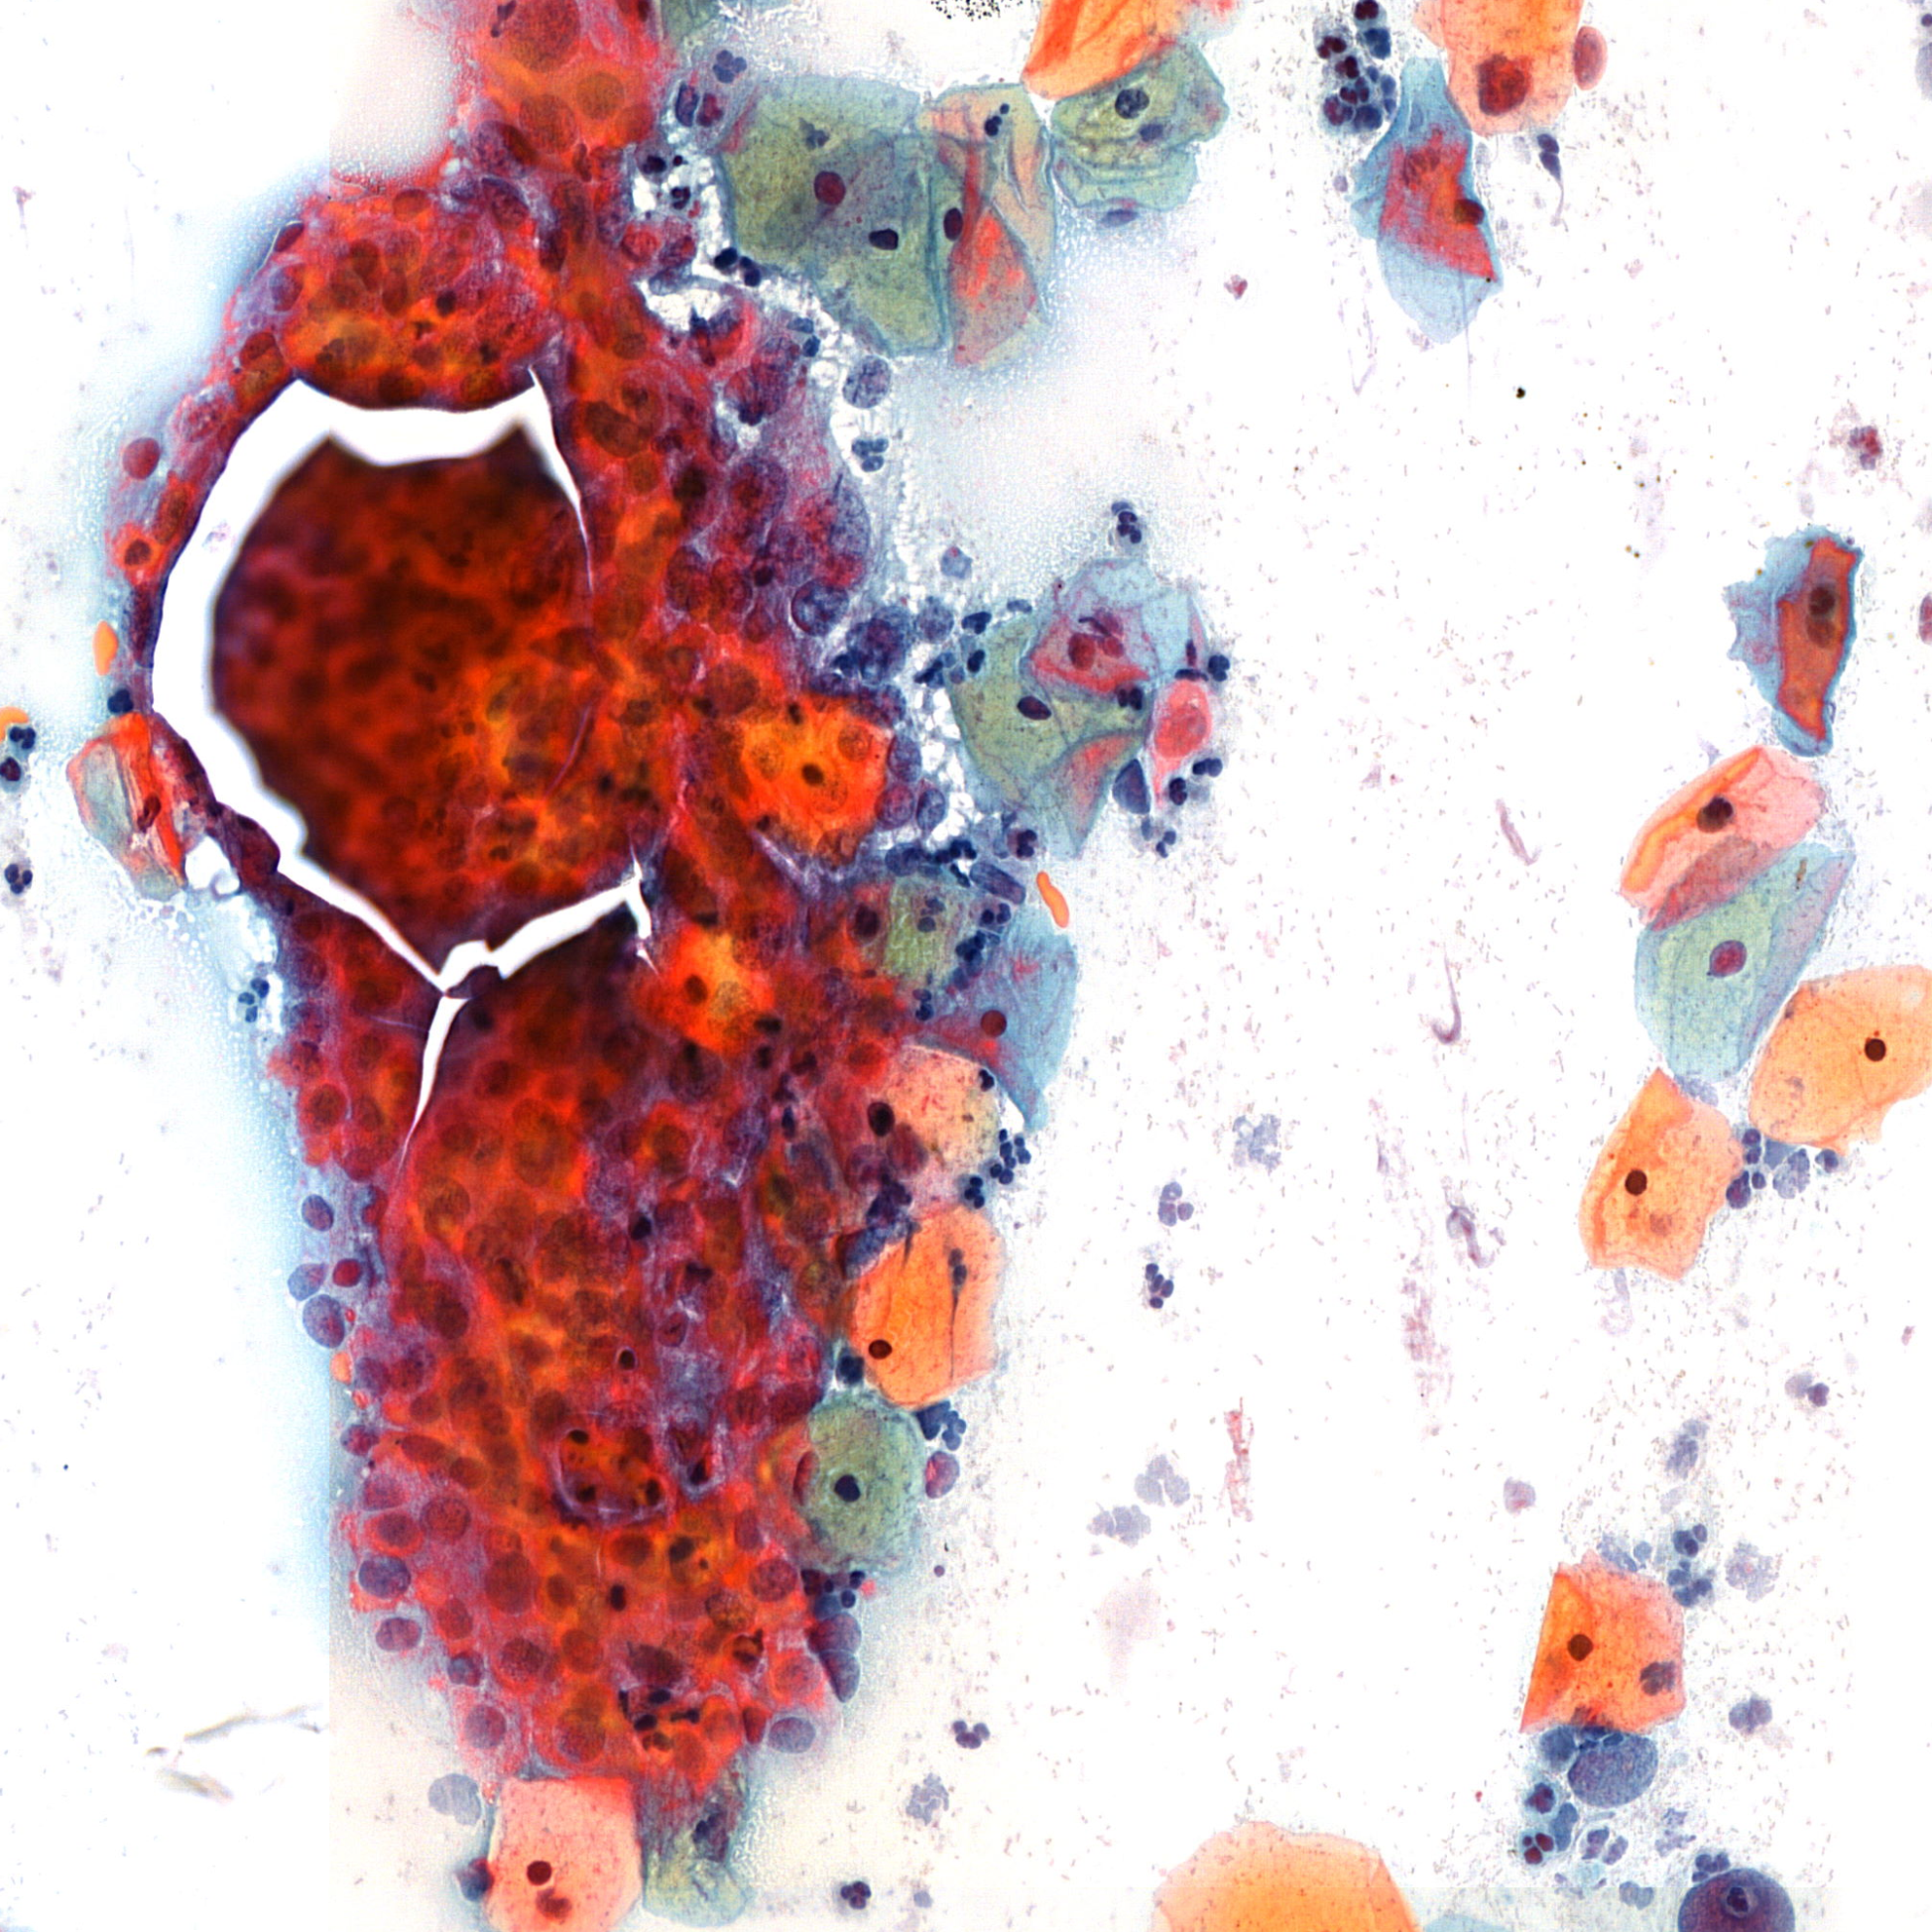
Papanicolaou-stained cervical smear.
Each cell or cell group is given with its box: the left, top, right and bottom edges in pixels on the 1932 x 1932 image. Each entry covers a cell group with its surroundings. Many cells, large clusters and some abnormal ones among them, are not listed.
Abnormal epithelial cells at left=279, top=1386, right=547, bottom=1614